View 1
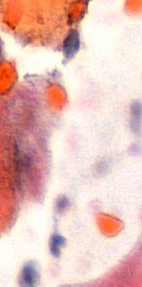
Cervical cytology (conventional smear), Papanicolaou stain.
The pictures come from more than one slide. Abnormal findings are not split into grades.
Read as not interpretable.
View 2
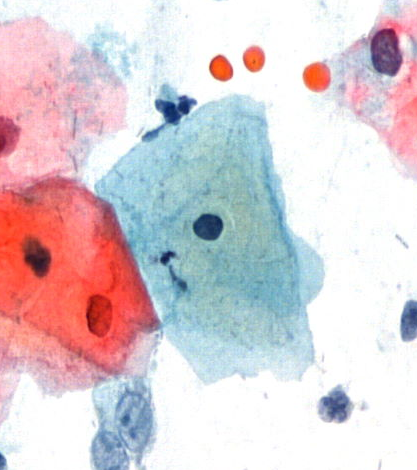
Interpretation: no epithelial abnormality (NILM).
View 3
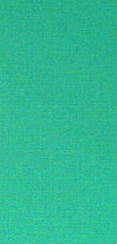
Interpretation: not interpretable.
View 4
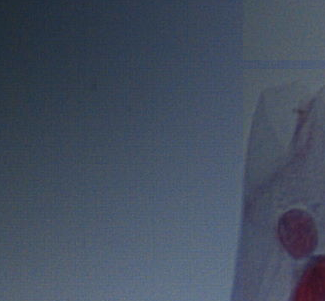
Interpretation: not interpretable.
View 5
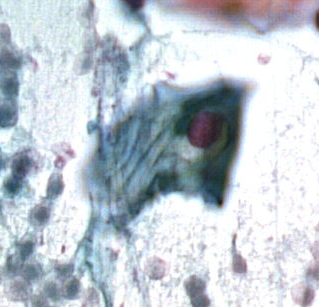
Not interpretable.